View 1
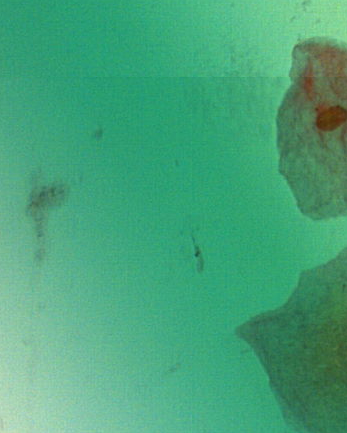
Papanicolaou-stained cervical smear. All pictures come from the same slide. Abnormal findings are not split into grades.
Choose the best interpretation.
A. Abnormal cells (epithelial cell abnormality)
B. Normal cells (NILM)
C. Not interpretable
C. Not interpretable
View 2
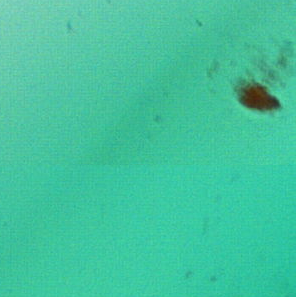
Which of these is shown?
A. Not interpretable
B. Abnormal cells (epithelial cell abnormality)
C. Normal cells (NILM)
A. Not interpretable